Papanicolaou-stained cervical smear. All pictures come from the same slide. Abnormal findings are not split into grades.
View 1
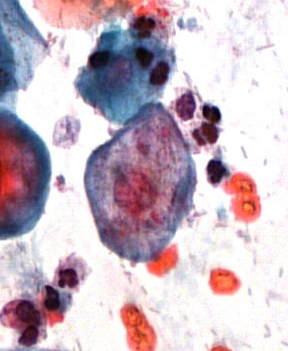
Classified as abnormal epithelial cells.
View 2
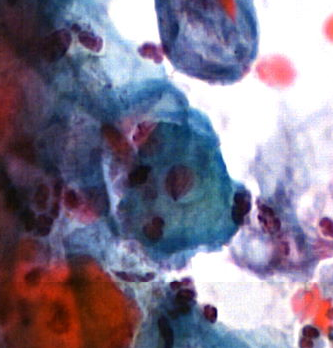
Classified as normal, NILM.
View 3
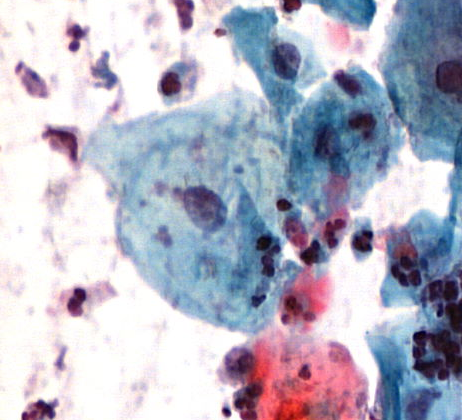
Normal, NILM.